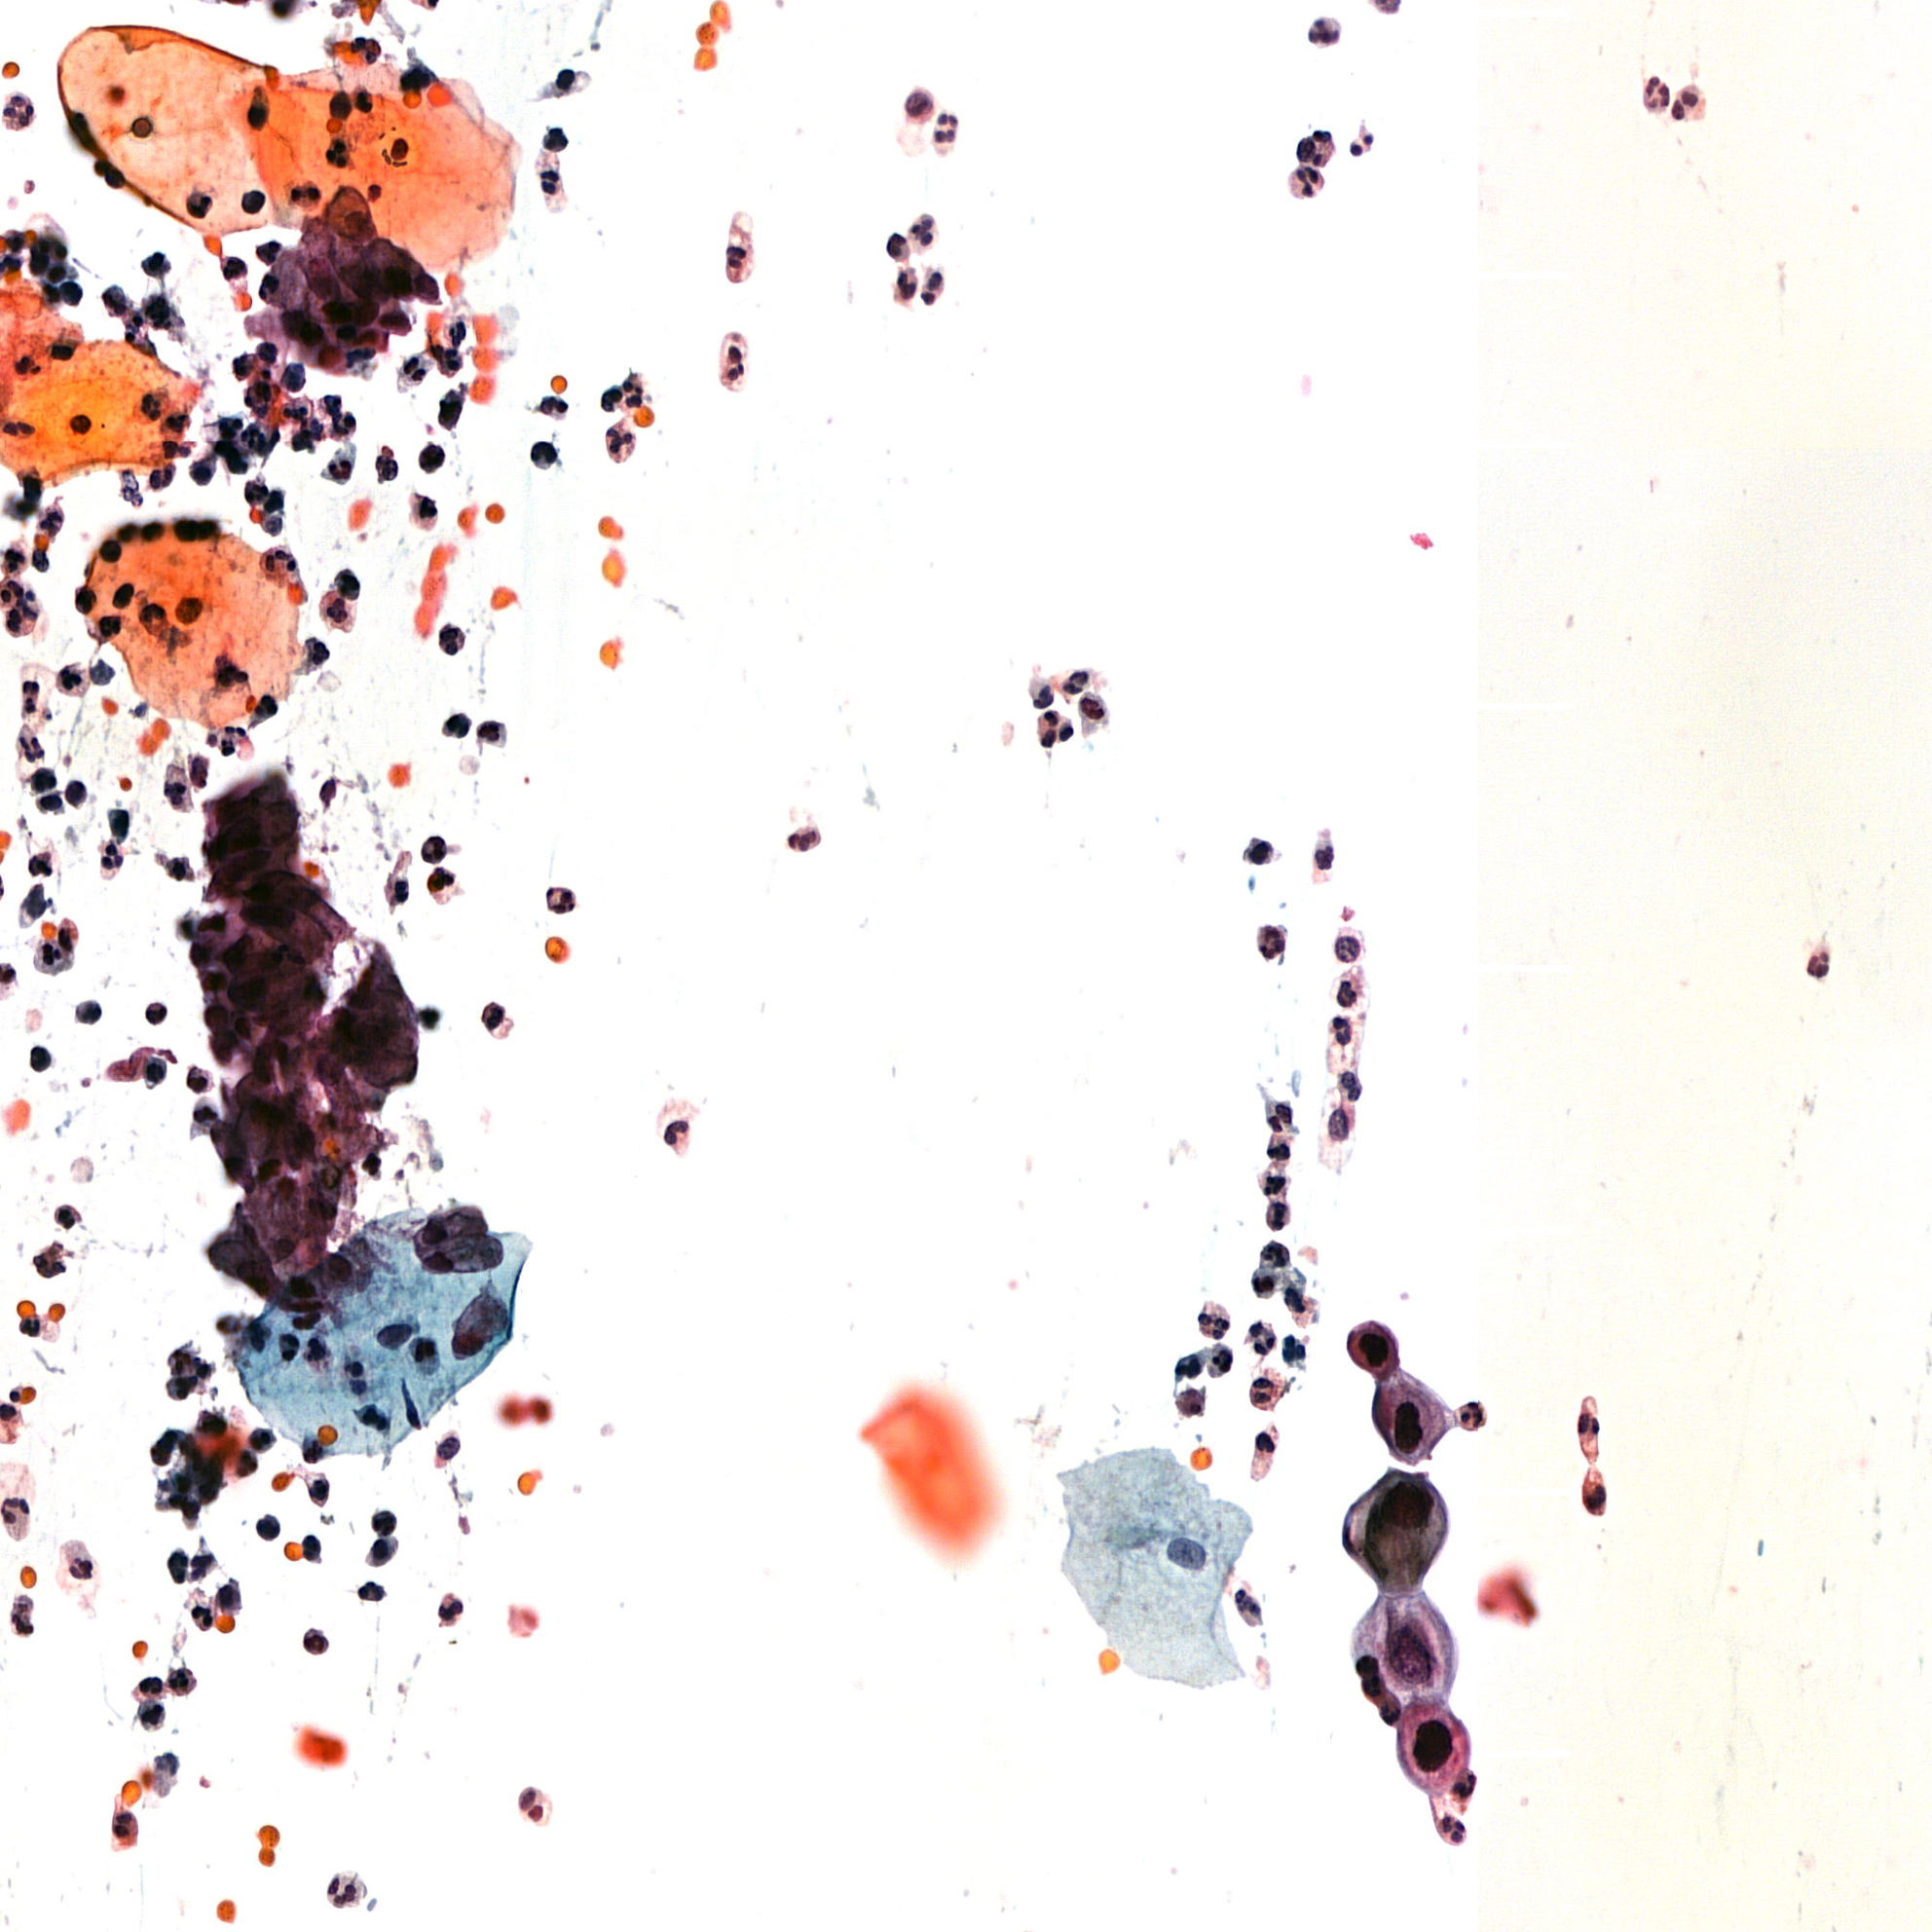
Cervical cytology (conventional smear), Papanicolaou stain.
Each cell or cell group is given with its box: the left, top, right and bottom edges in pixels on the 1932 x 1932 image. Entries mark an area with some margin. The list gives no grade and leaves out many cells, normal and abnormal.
1. Normal cells (NILM): left=0, top=0, right=616, bottom=372
2. Epithelial cell abnormality: left=1254, top=1388, right=1535, bottom=1672